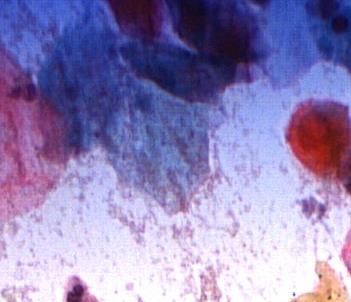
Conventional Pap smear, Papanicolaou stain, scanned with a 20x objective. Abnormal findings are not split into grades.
Interpretation: not suitable for evaluation.